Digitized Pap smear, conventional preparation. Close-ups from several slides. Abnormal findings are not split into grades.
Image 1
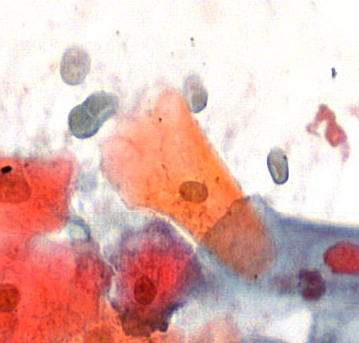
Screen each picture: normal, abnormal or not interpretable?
Interpretation: normal cells (NILM).
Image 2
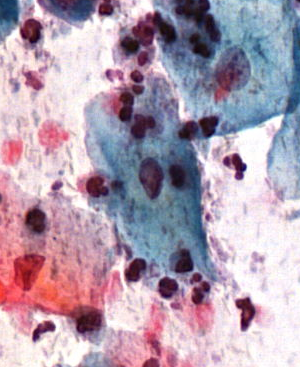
Seen here: normal cells (NILM).
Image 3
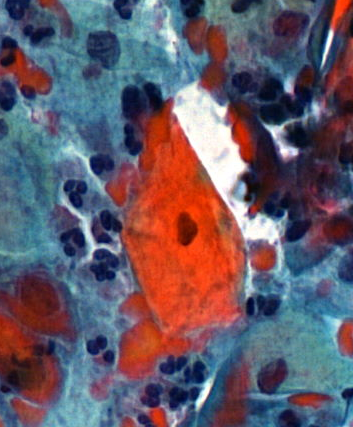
Seen here: normal cells (NILM).